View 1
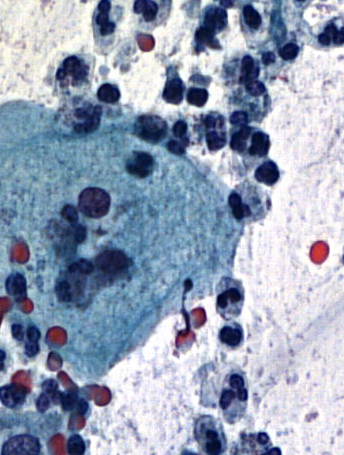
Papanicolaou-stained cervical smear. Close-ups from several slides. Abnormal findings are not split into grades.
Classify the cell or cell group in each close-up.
Seen here: normal cells (NILM).
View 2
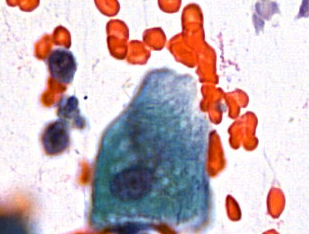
Interpretation: normal cells (NILM).
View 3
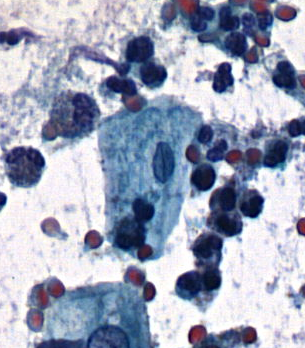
Interpretation: normal cells (NILM).
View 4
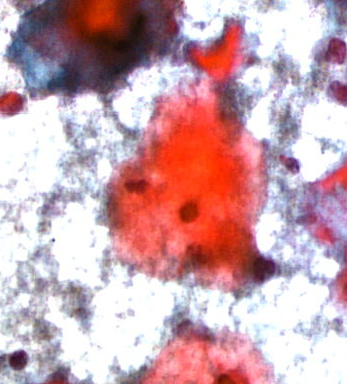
Seen here: normal cells (NILM).
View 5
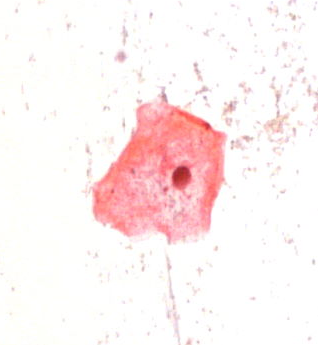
Classified as normal cells (NILM).